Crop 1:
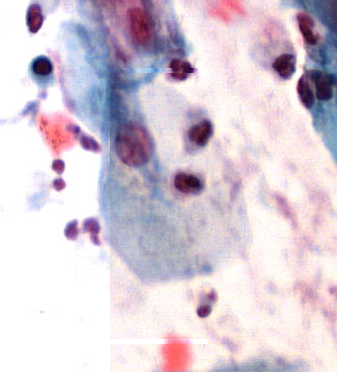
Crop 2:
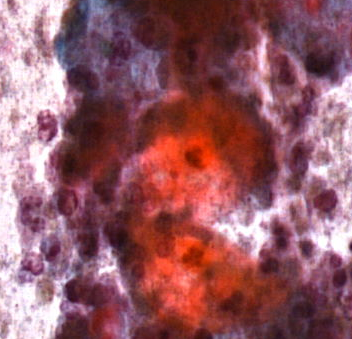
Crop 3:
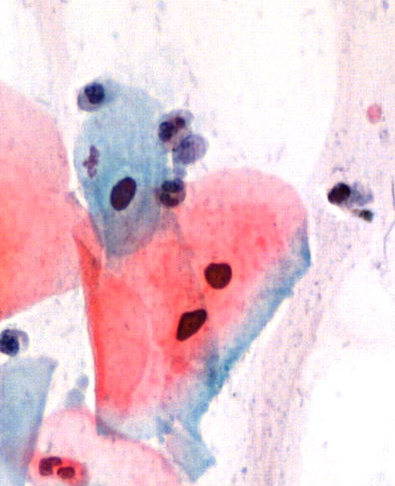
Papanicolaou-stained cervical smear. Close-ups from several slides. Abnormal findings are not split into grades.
Crop 1: normal, NILM
Crop 2: unsuitable for assessment
Crop 3: normal, NILM